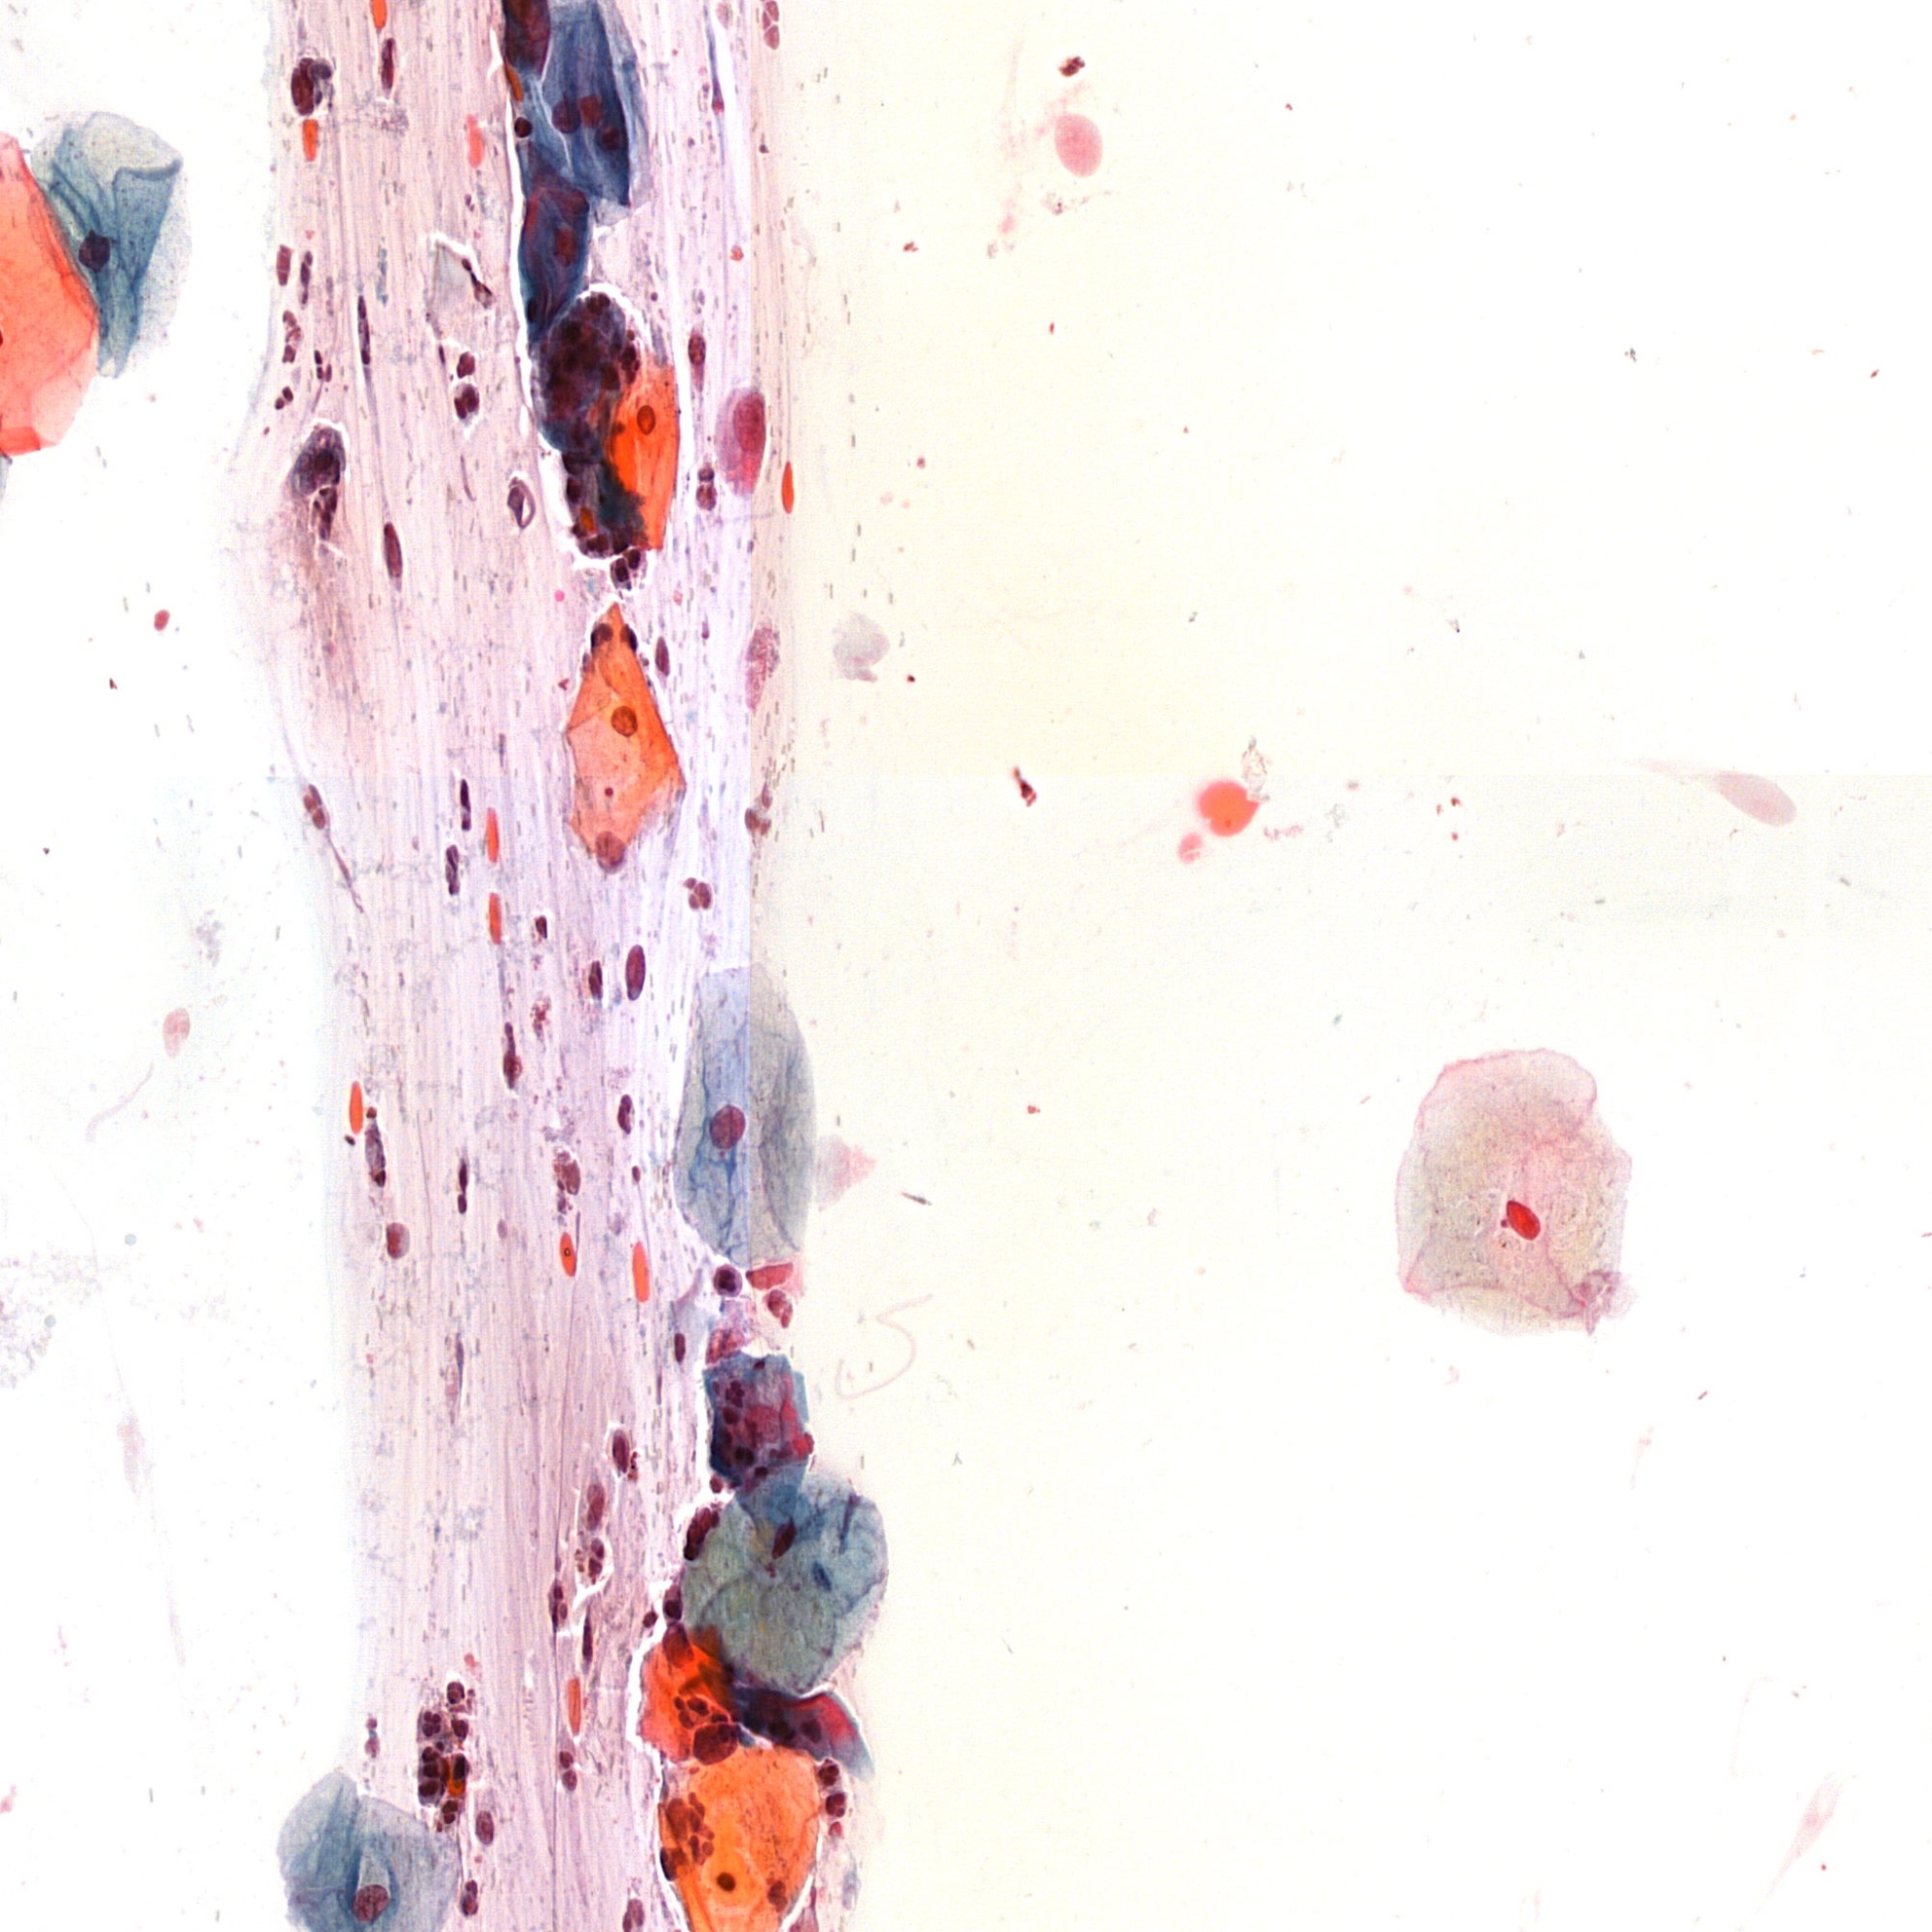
Digitized Pap smear, conventional preparation.
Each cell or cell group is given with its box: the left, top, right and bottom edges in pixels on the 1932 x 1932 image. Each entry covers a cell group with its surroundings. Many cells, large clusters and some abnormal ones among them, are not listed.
1. Normal, NILM: left=582, top=882, right=908, bottom=1352